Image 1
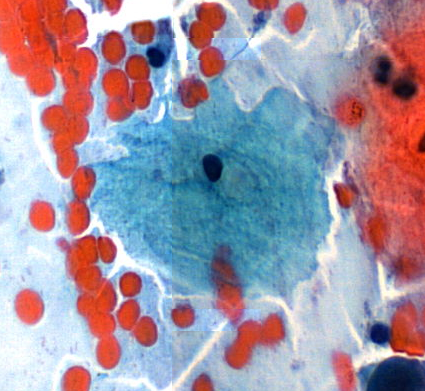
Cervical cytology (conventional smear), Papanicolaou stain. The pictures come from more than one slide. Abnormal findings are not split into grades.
Read as normal cells (NILM).
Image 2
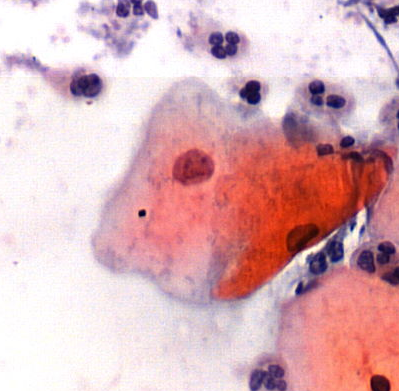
Normal cells (NILM).
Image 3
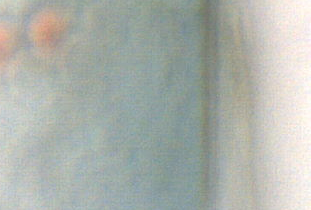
Seen here: not interpretable.
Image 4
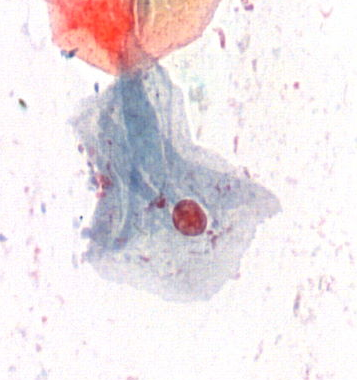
Normal cells (NILM).